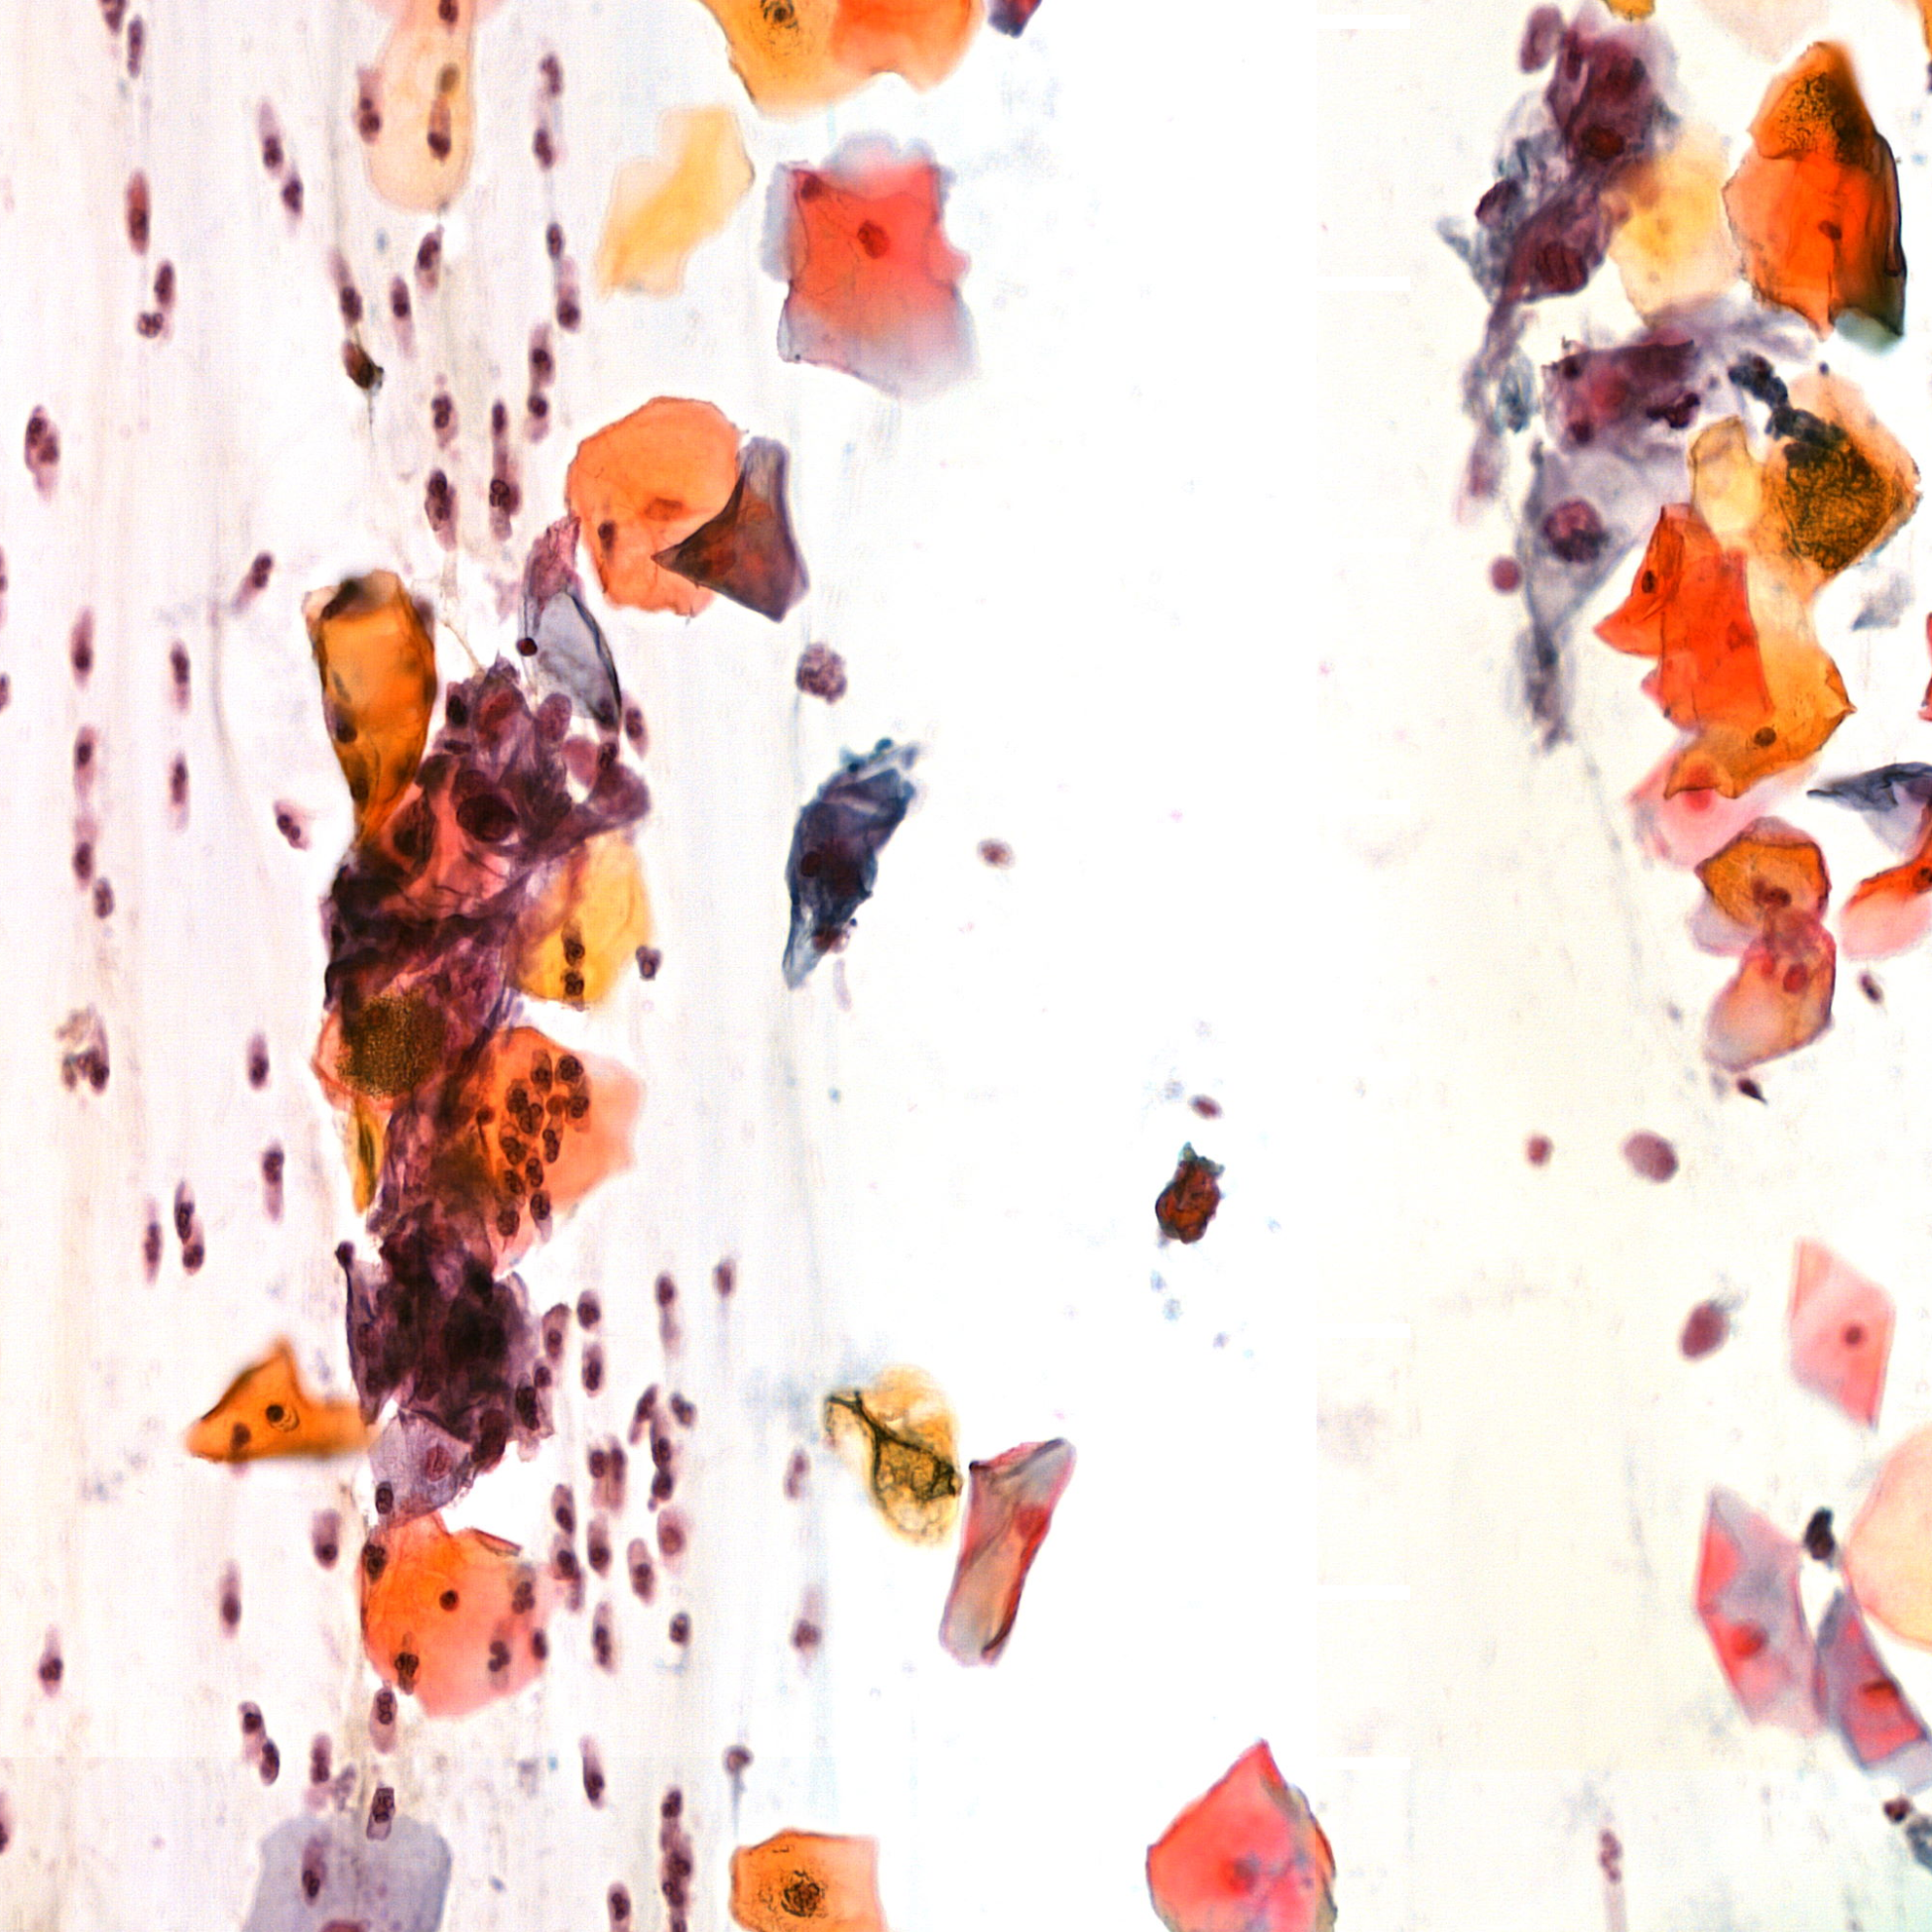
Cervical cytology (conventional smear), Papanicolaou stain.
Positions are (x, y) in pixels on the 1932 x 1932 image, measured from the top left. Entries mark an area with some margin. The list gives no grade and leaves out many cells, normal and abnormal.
- (1571, 196): abnormal cells (epithelial cell abnormality)
- (881, 325): negative for intraepithelial lesion or malignancy (NILM)
- (733, 527): negative for intraepithelial lesion or malignancy (NILM)
- (353, 1868): negative for intraepithelial lesion or malignancy (NILM)